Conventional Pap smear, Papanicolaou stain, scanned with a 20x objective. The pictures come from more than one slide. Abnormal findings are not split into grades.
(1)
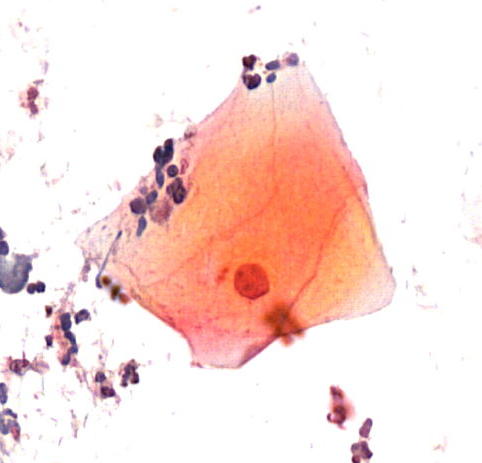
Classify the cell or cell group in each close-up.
Interpretation: no epithelial abnormality (NILM).
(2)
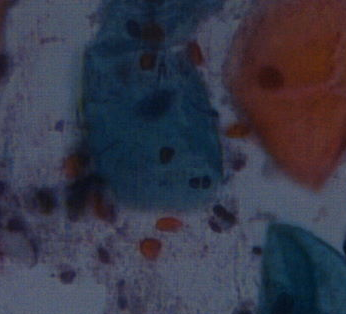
Interpretation: not interpretable.
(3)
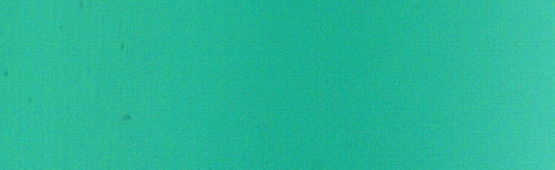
Not interpretable.
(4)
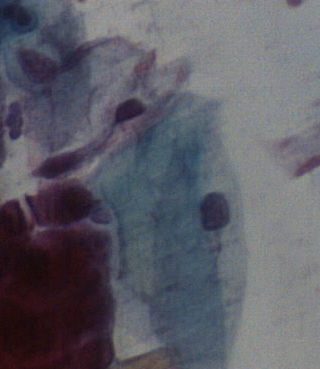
No epithelial abnormality (NILM).
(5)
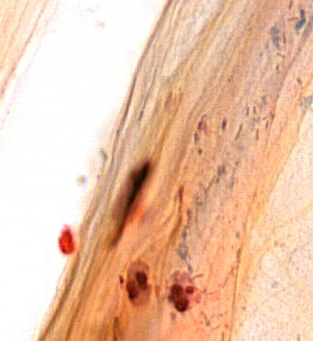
Seen here: abnormal epithelial cells.